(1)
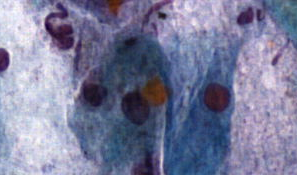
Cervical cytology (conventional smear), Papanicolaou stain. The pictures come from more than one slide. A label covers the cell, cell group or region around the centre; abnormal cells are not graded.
Interpretation: negative for intraepithelial lesion or malignancy (NILM).
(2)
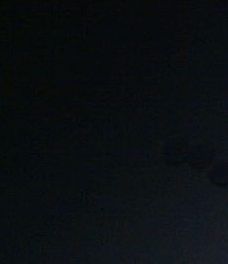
Seen here: unsuitable for assessment.
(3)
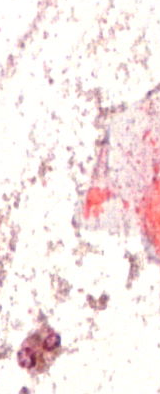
Seen here: unsuitable for assessment.
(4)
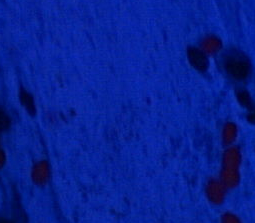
Read as unsuitable for assessment.
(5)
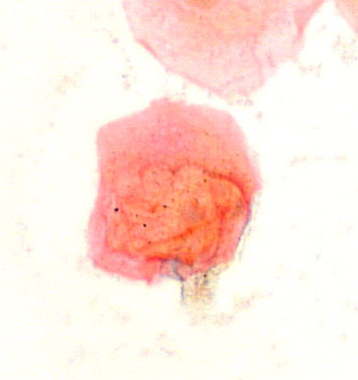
Read as unsuitable for assessment.
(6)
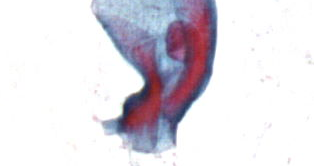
Interpretation: unsuitable for assessment.
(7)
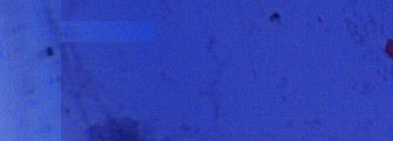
Interpretation: unsuitable for assessment.
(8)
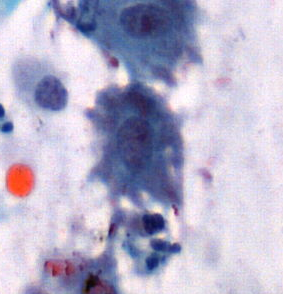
Read as negative for intraepithelial lesion or malignancy (NILM).